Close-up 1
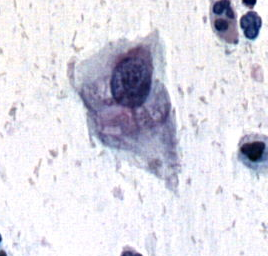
Digitized Pap smear, conventional preparation.
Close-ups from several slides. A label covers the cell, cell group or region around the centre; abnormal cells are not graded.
Screening result: epithelial cell abnormality
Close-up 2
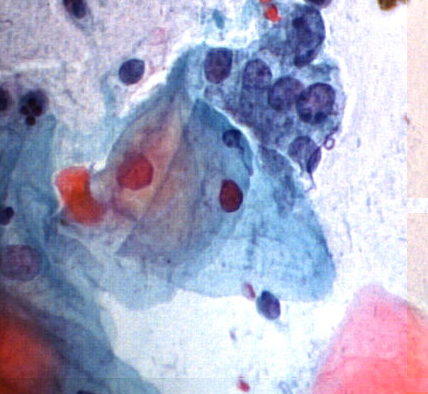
Screening result: no epithelial abnormality (NILM)
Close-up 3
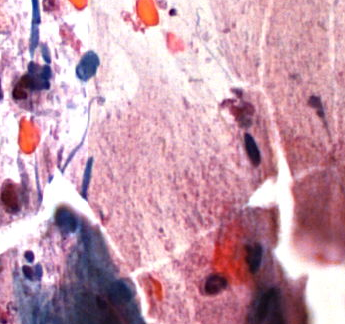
Screening result: not suitable for evaluation
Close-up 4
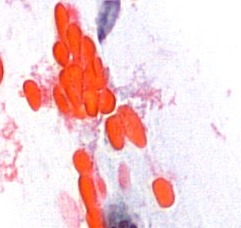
Screening result: not suitable for evaluation
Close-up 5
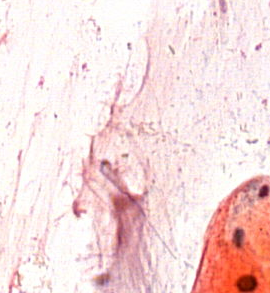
Screening result: not suitable for evaluation